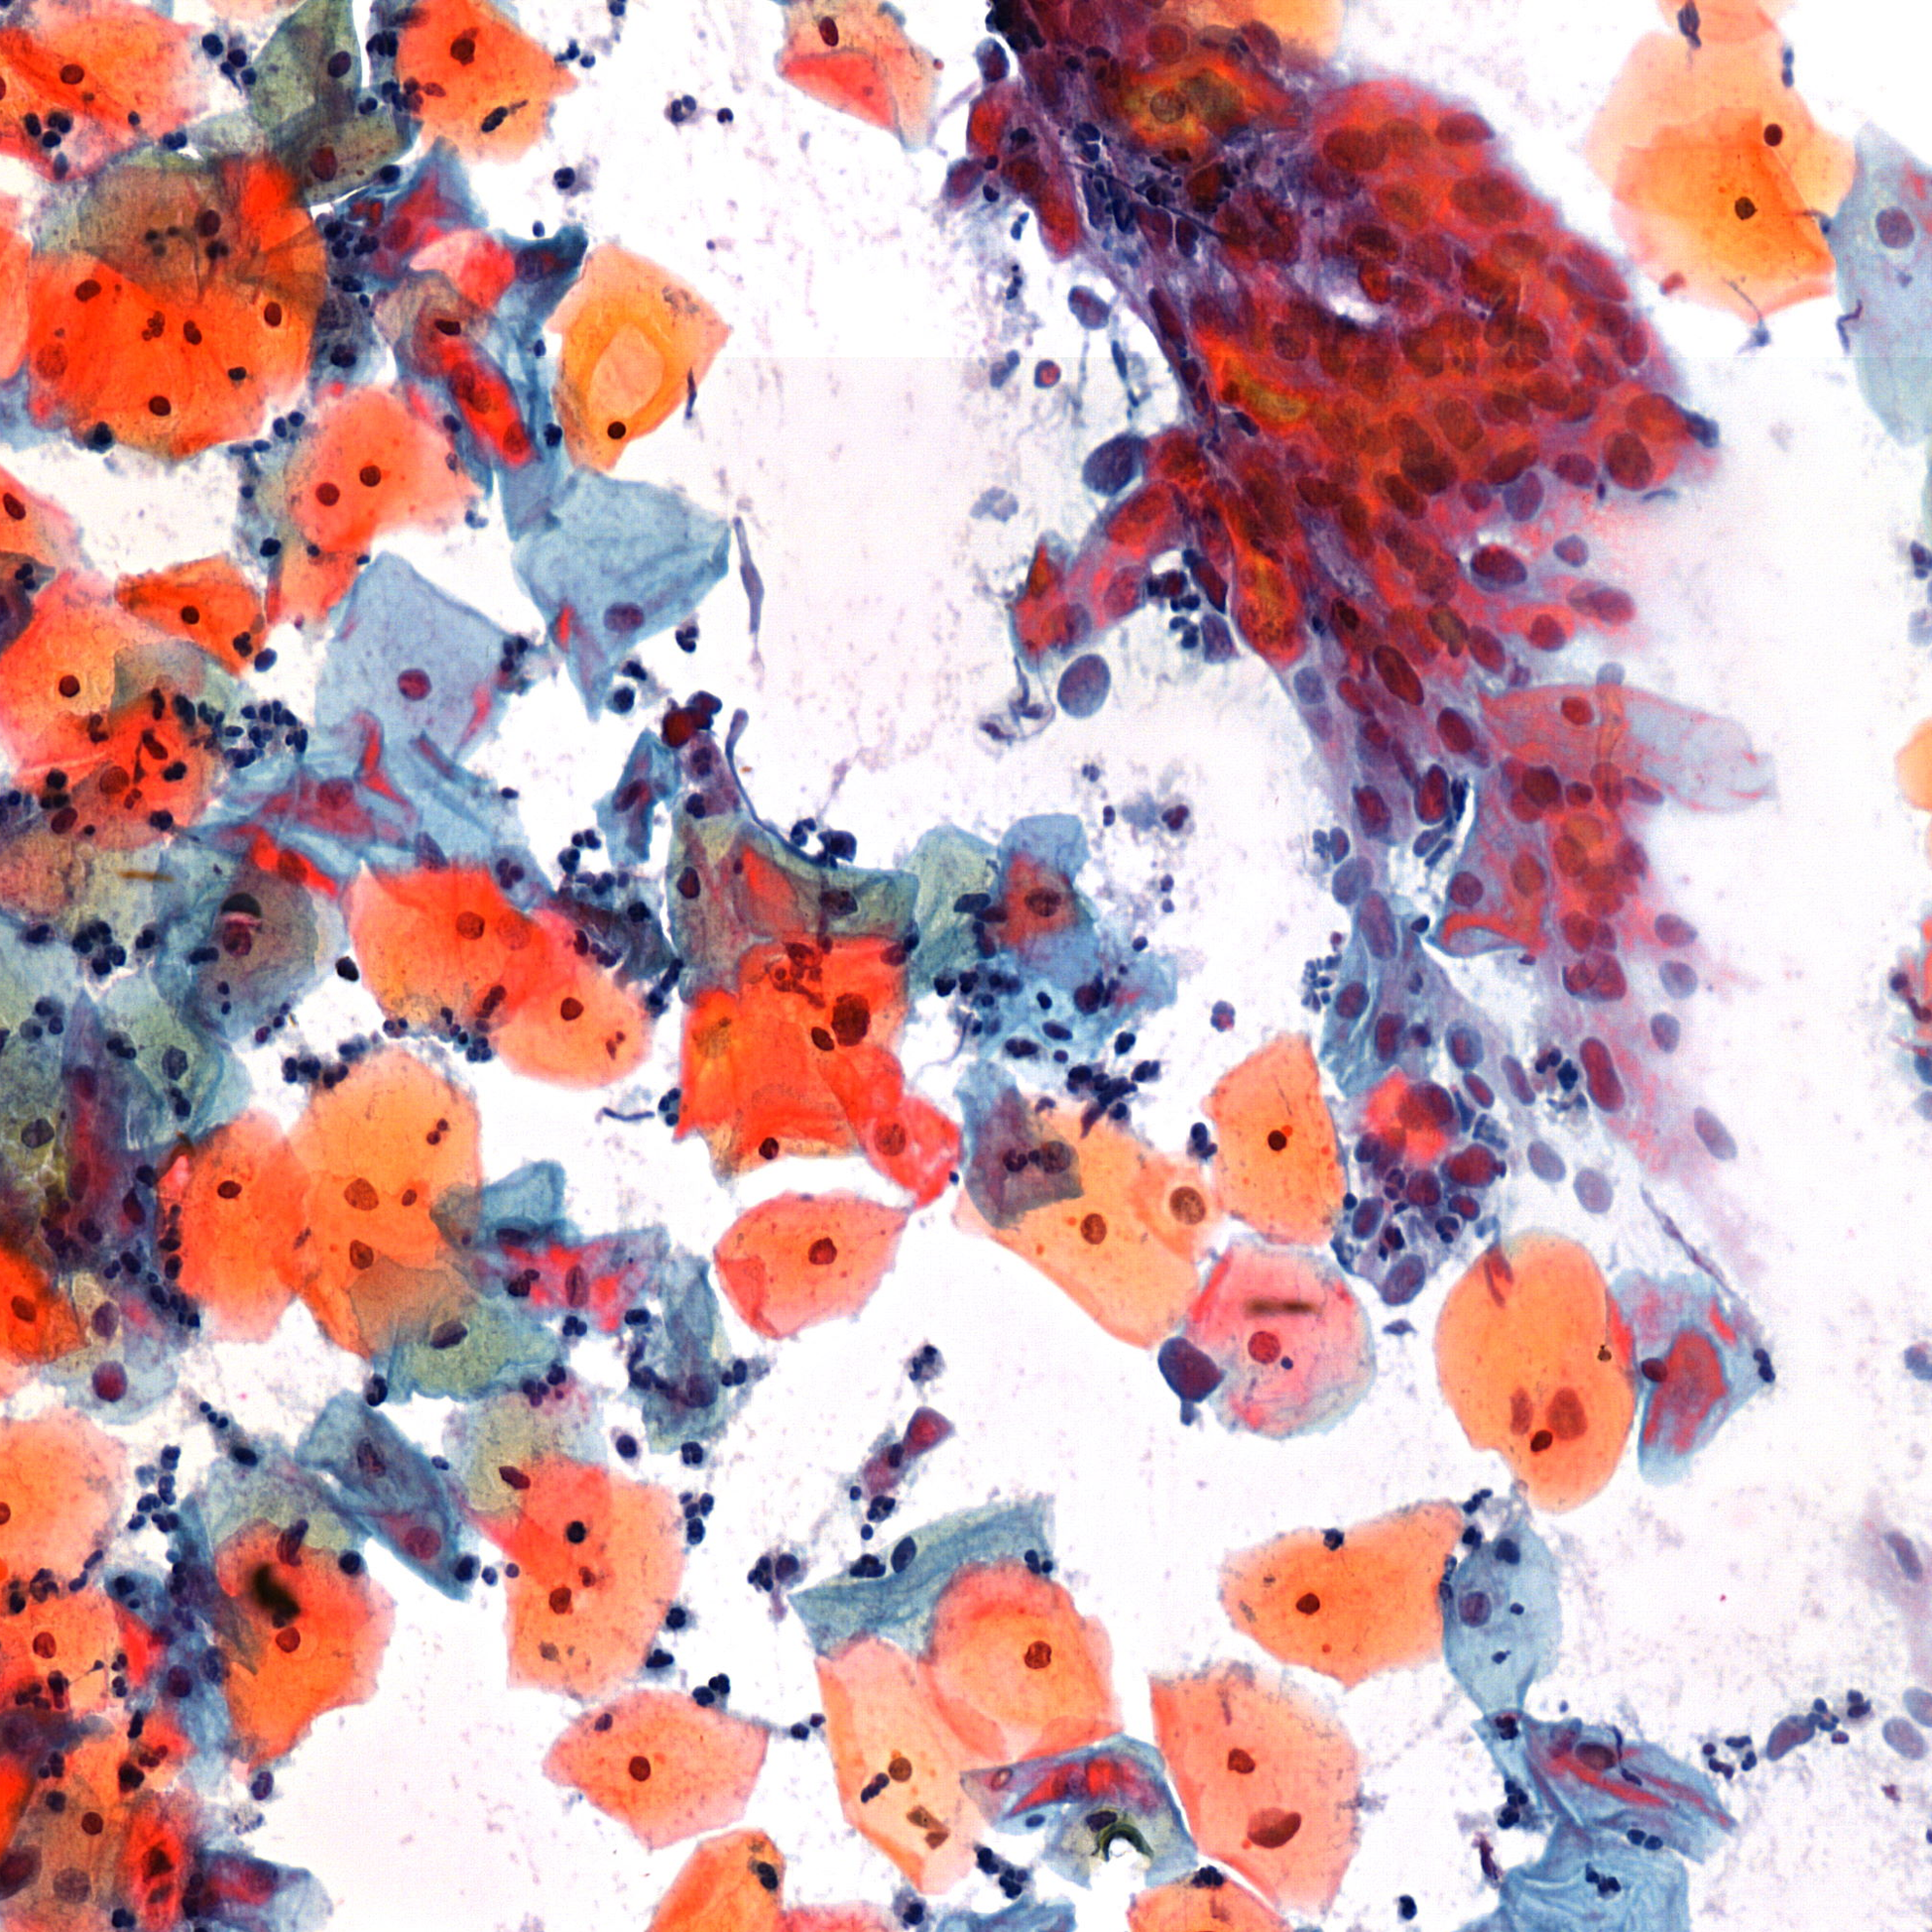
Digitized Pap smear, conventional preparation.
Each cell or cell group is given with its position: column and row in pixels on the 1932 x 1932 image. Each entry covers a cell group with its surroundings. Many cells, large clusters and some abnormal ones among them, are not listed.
1. Normal, NILM: column 172, row 201
2. Normal, NILM: column 1883, row 292
3. Normal, NILM: column 616, row 568
4. Abnormal cells (epithelial cell abnormality): column 1071, row 603
5. Not interpretable: column 44, row 855
6. Normal, NILM: column 236, row 948
7. Normal, NILM: column 1029, row 1150
8. Not interpretable: column 1692, row 1373
9. Normal, NILM: column 927, row 1582
10. Normal, NILM: column 62, row 1874
11. Normal, NILM: column 1014, row 1927